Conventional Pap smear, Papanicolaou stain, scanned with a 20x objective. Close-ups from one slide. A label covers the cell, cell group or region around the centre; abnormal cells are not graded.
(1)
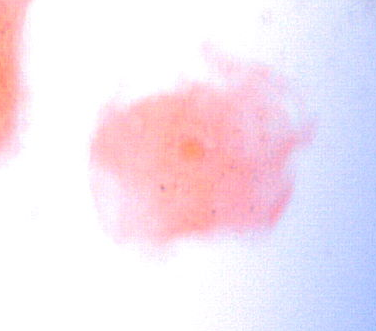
Screening result: not interpretable
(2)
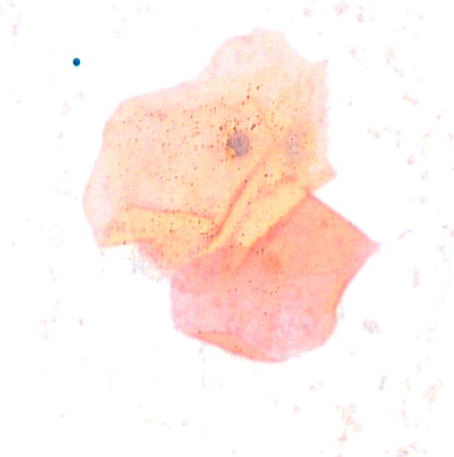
Screening result: normal, NILM
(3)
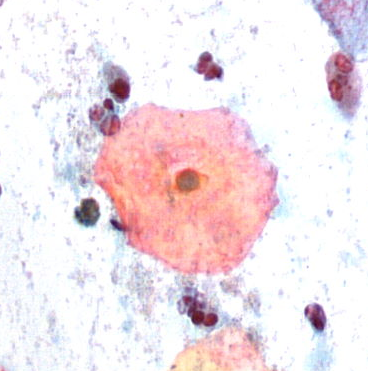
Screening result: normal, NILM